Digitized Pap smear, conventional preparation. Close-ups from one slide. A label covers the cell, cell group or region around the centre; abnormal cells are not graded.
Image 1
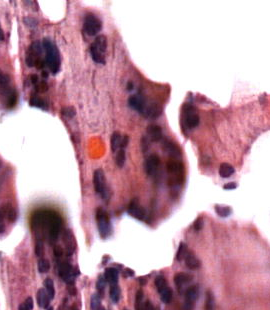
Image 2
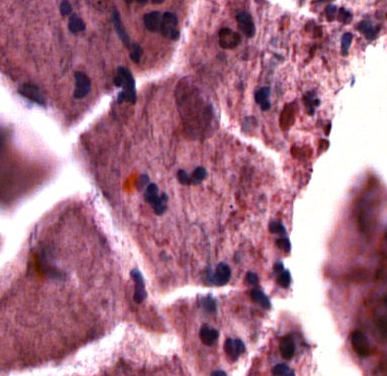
Image 1: not interpretable
Image 2: not interpretable